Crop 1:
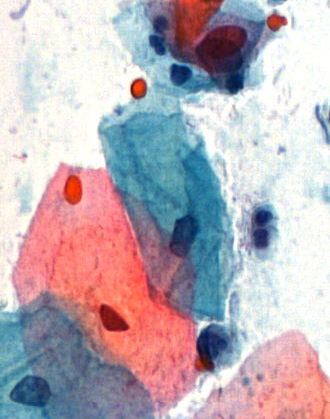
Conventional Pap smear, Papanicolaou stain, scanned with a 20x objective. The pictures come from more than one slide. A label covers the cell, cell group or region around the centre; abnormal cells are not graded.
Read as negative for intraepithelial lesion or malignancy (NILM).
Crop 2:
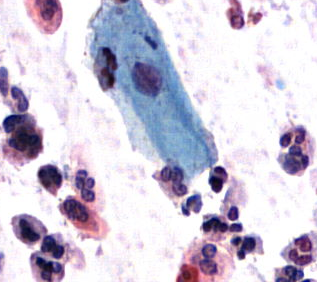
Negative for intraepithelial lesion or malignancy (NILM).
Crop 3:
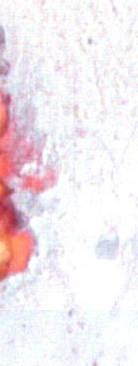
Seen here: unsuitable for assessment.
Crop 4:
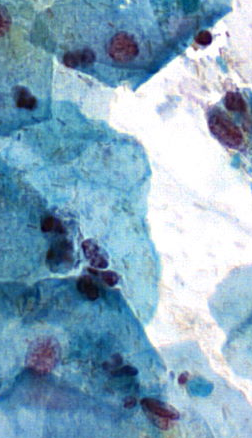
Read as negative for intraepithelial lesion or malignancy (NILM).
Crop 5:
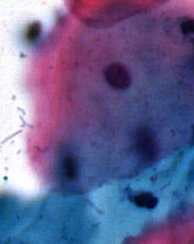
Negative for intraepithelial lesion or malignancy (NILM).